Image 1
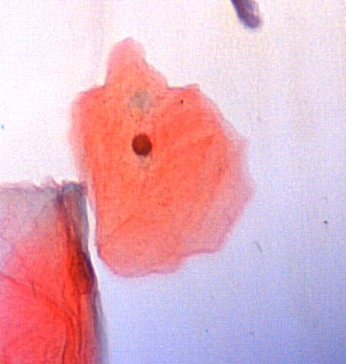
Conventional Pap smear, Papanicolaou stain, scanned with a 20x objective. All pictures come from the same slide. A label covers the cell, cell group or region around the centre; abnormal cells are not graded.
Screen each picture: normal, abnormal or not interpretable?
Read as negative for intraepithelial lesion or malignancy (NILM).
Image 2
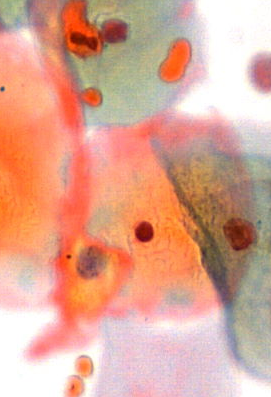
Read as negative for intraepithelial lesion or malignancy (NILM).
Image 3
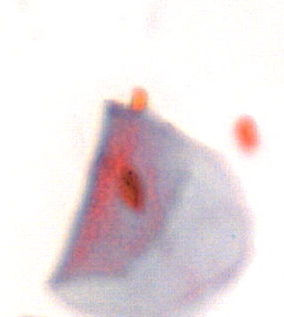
Interpretation: not interpretable.
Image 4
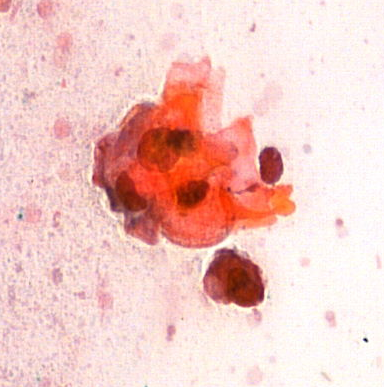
Interpretation: epithelial cell abnormality.
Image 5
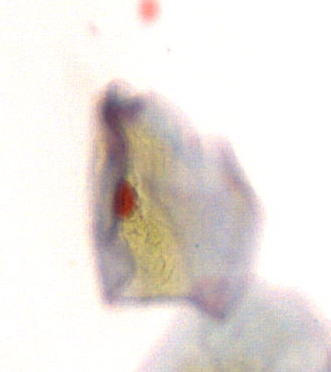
Classified as not interpretable.